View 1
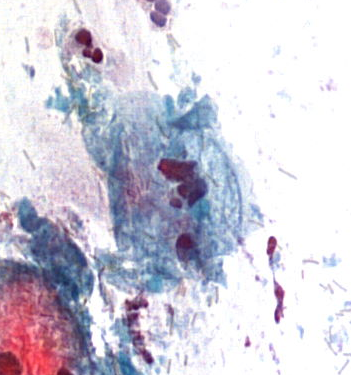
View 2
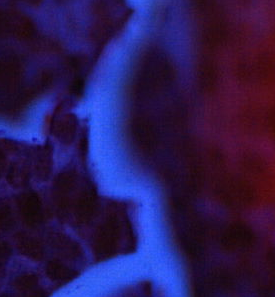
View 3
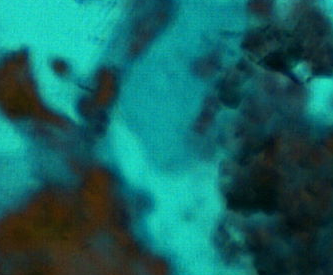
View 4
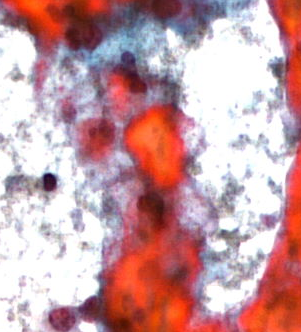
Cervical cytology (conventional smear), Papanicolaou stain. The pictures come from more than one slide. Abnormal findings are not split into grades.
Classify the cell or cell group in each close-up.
View 1: normal cells (NILM)
View 2: unsuitable for assessment
View 3: unsuitable for assessment
View 4: unsuitable for assessment